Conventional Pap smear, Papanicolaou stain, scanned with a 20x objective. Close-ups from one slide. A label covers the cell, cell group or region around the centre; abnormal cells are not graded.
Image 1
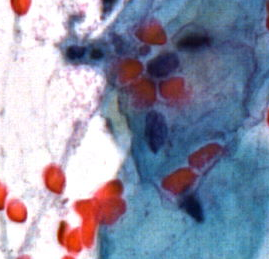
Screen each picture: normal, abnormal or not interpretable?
Read as normal cells (NILM).
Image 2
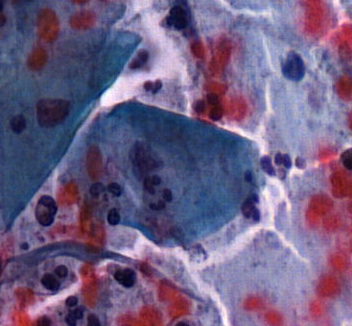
Classified as normal cells (NILM).
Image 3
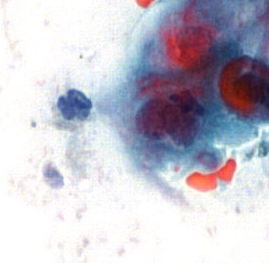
Read as epithelial cell abnormality.
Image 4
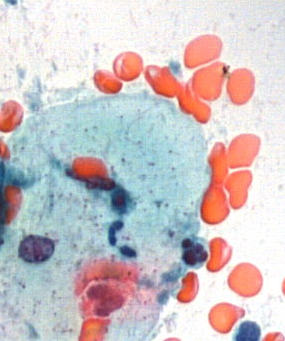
Seen here: normal cells (NILM).
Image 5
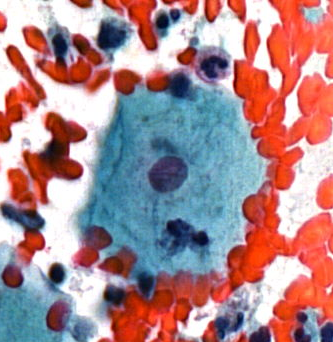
Normal cells (NILM).
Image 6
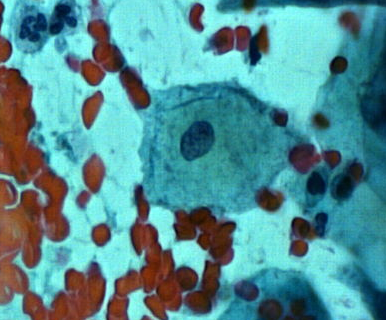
Classified as normal cells (NILM).
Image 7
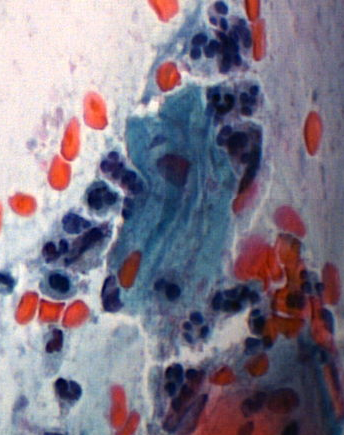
Seen here: normal cells (NILM).
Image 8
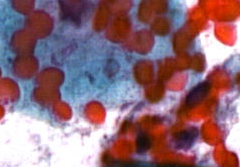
Normal cells (NILM).